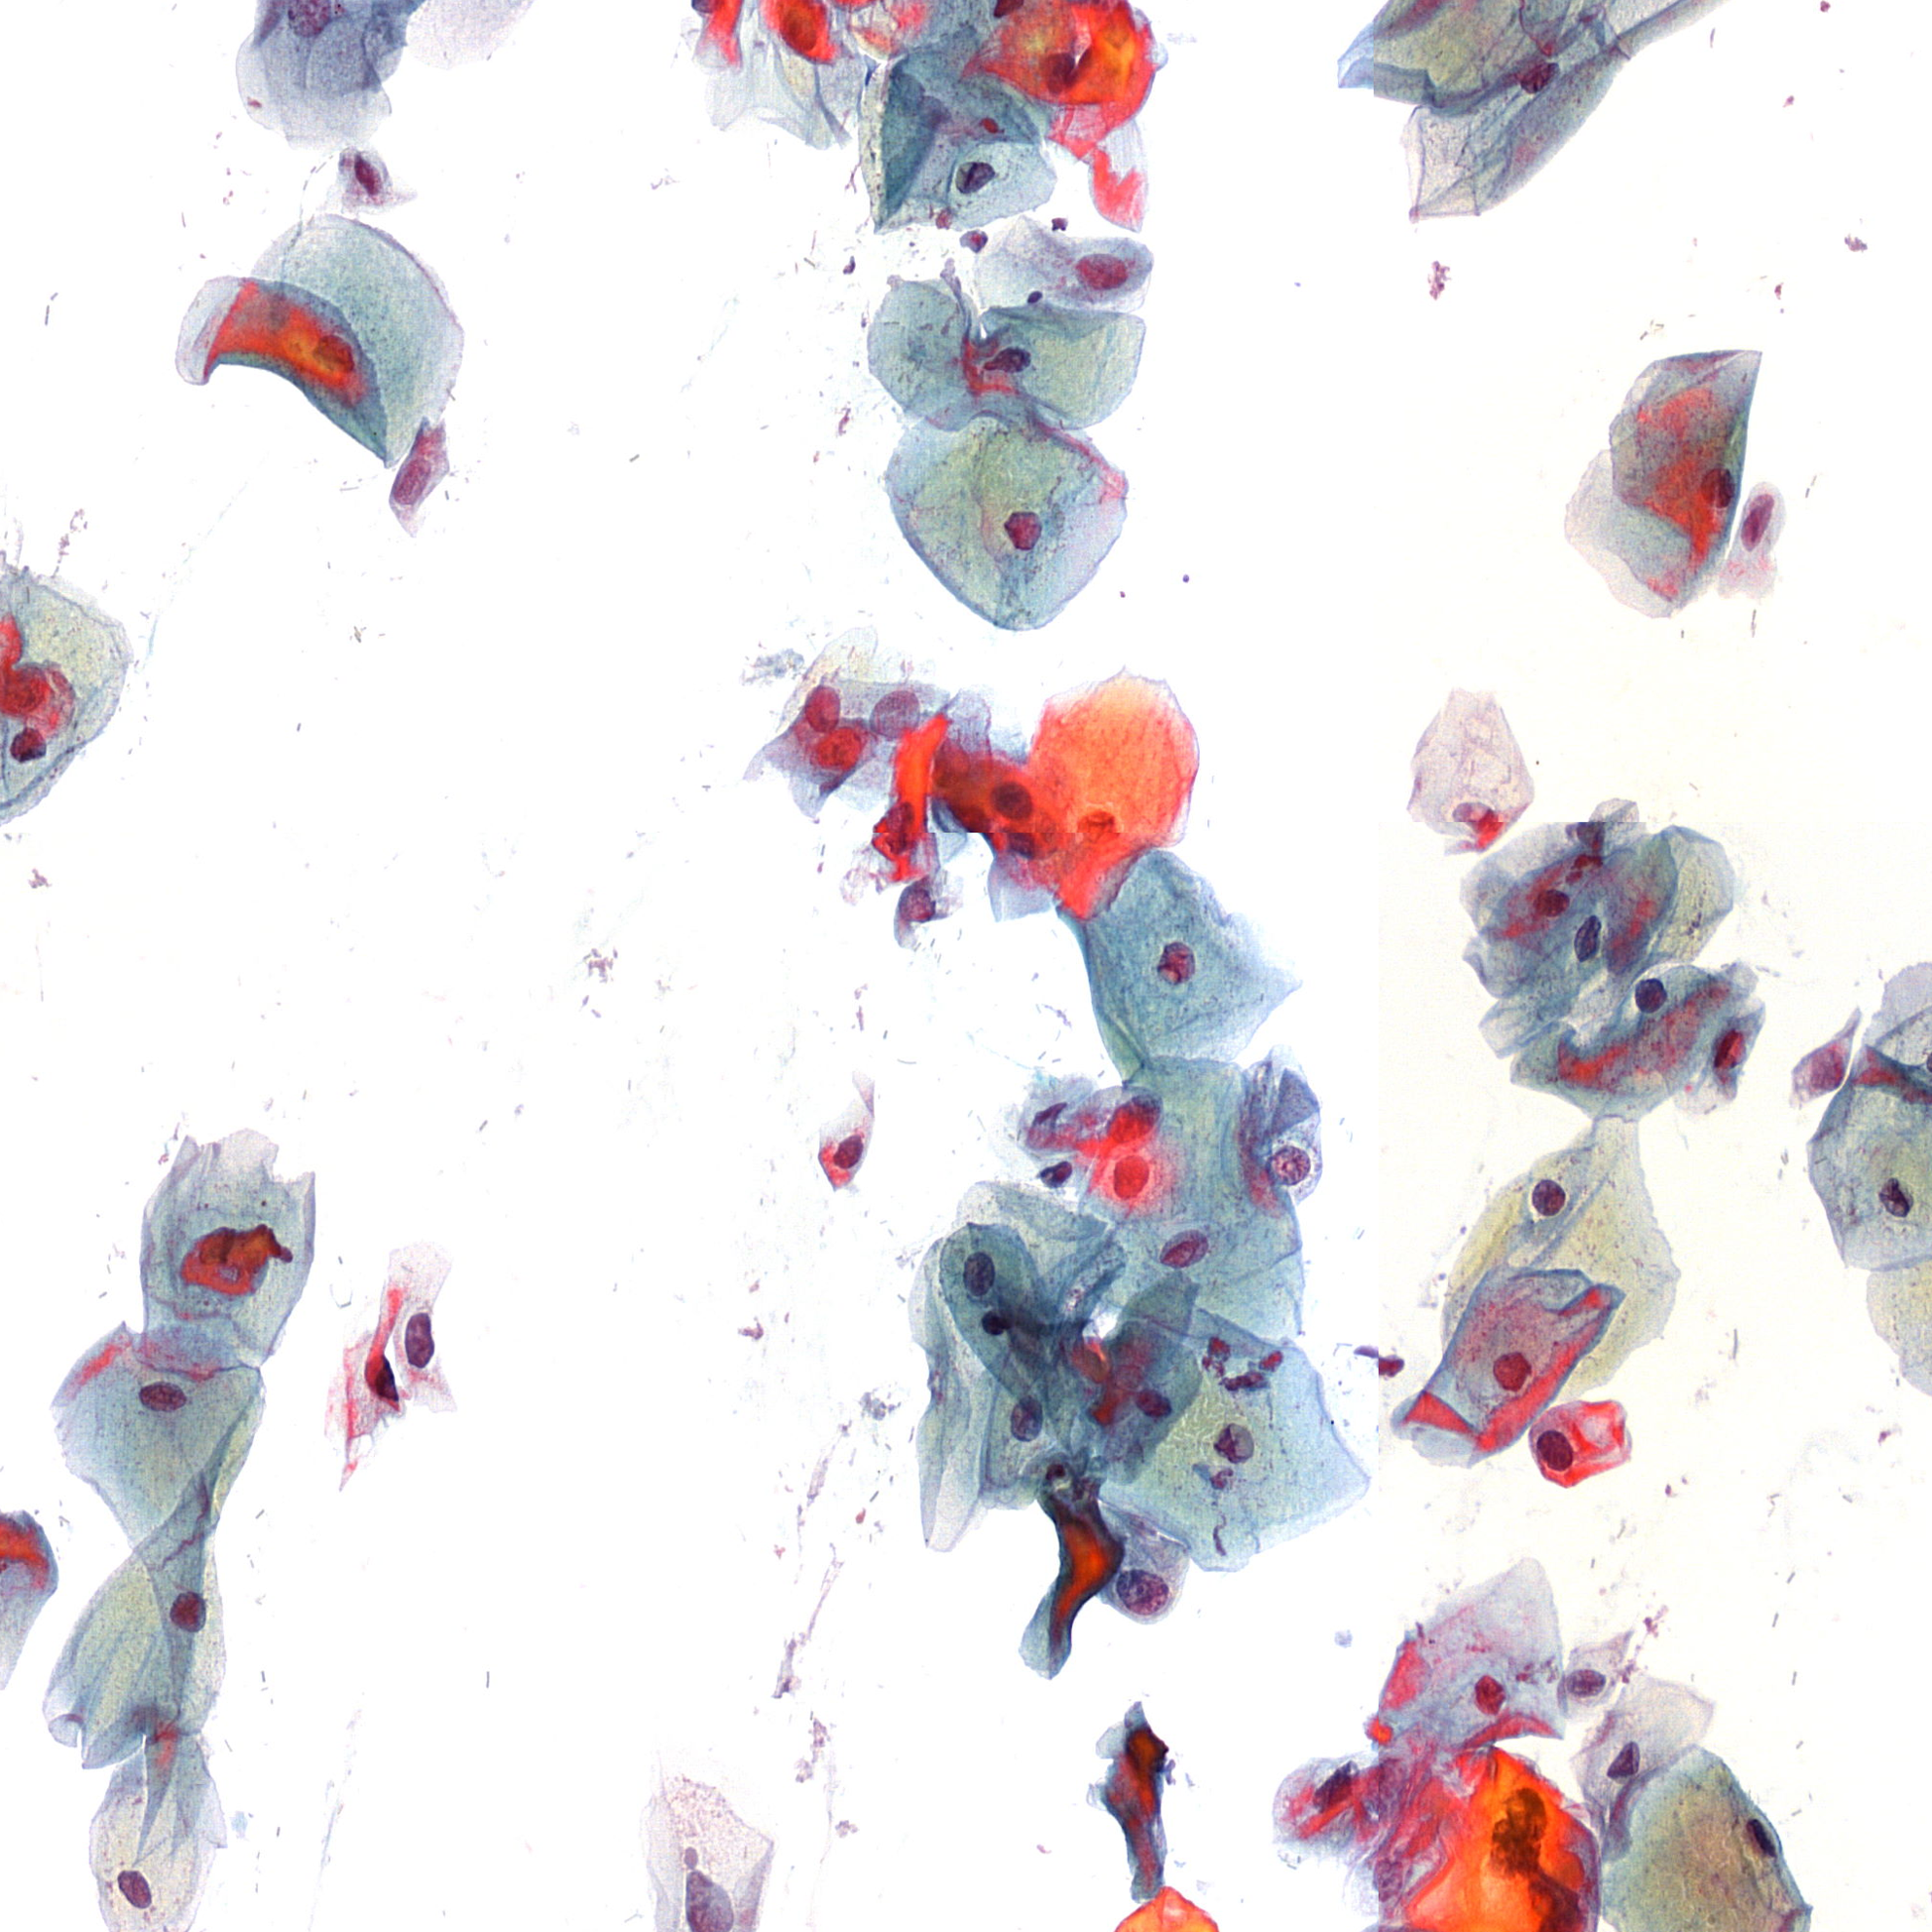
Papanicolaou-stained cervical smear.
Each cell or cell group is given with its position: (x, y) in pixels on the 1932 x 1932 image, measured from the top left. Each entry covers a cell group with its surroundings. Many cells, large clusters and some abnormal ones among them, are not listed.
Normal, NILM: (344, 347); (1005, 511); (1471, 762); (159, 1412); (1724, 1866)
Not interpretable: (1671, 856)